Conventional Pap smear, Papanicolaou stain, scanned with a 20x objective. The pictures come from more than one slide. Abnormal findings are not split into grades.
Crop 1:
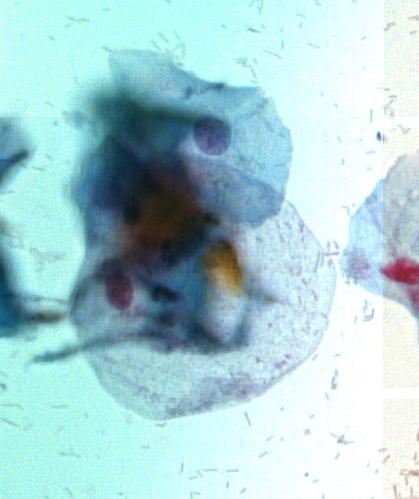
Screening result: not suitable for evaluation
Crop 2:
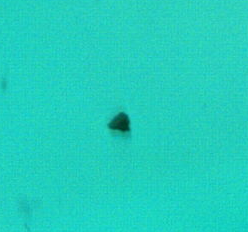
Screening result: not suitable for evaluation
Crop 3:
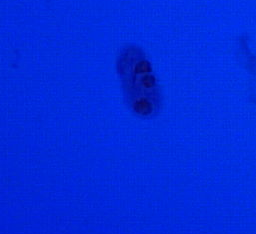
Screening result: not suitable for evaluation
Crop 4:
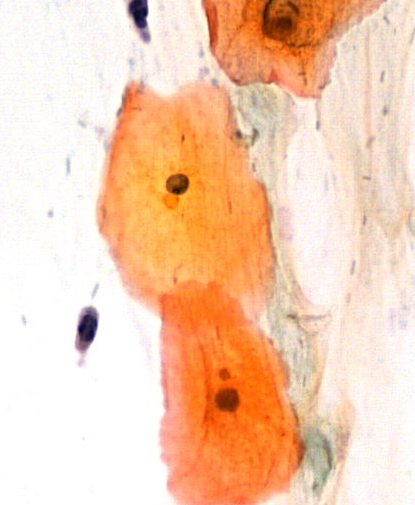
Screening result: normal, NILM